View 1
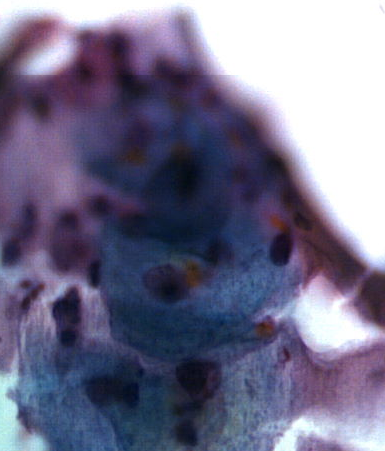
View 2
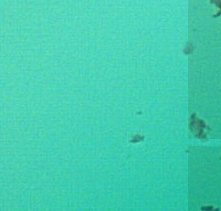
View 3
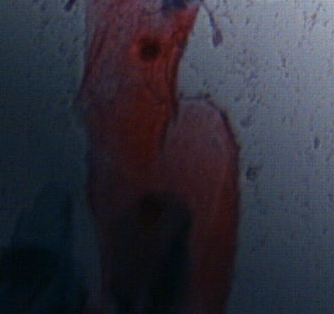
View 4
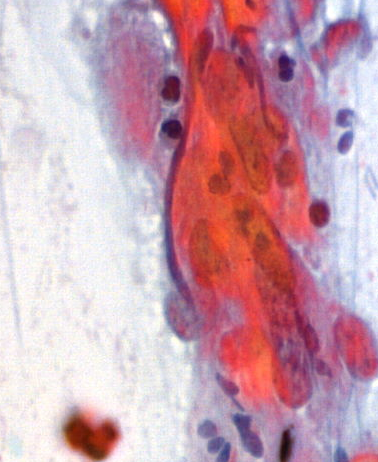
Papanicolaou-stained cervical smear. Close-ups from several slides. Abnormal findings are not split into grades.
View 1: normal cells (NILM)
View 2: not interpretable
View 3: not interpretable
View 4: abnormal epithelial cells